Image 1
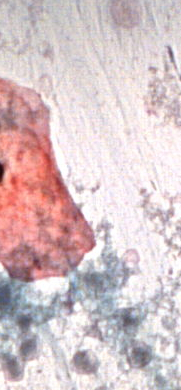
Conventional Pap smear, Papanicolaou stain, scanned with a 20x objective.
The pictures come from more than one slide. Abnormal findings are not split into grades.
{"screening_result": "not interpretable"}
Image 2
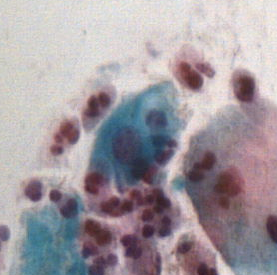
{"screening_result": "normal cells (NILM)"}
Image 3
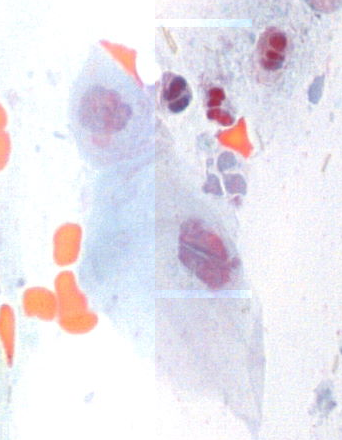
{"screening_result": "not interpretable"}
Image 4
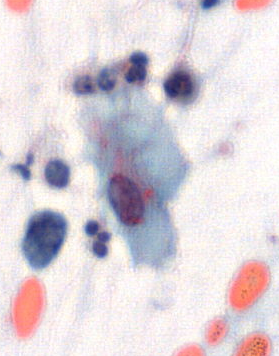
{"screening_result": "abnormal cells (epithelial cell abnormality)"}
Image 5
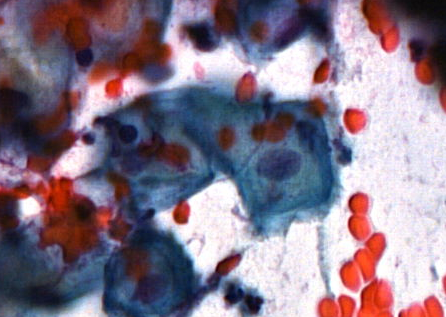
{"screening_result": "normal cells (NILM)"}